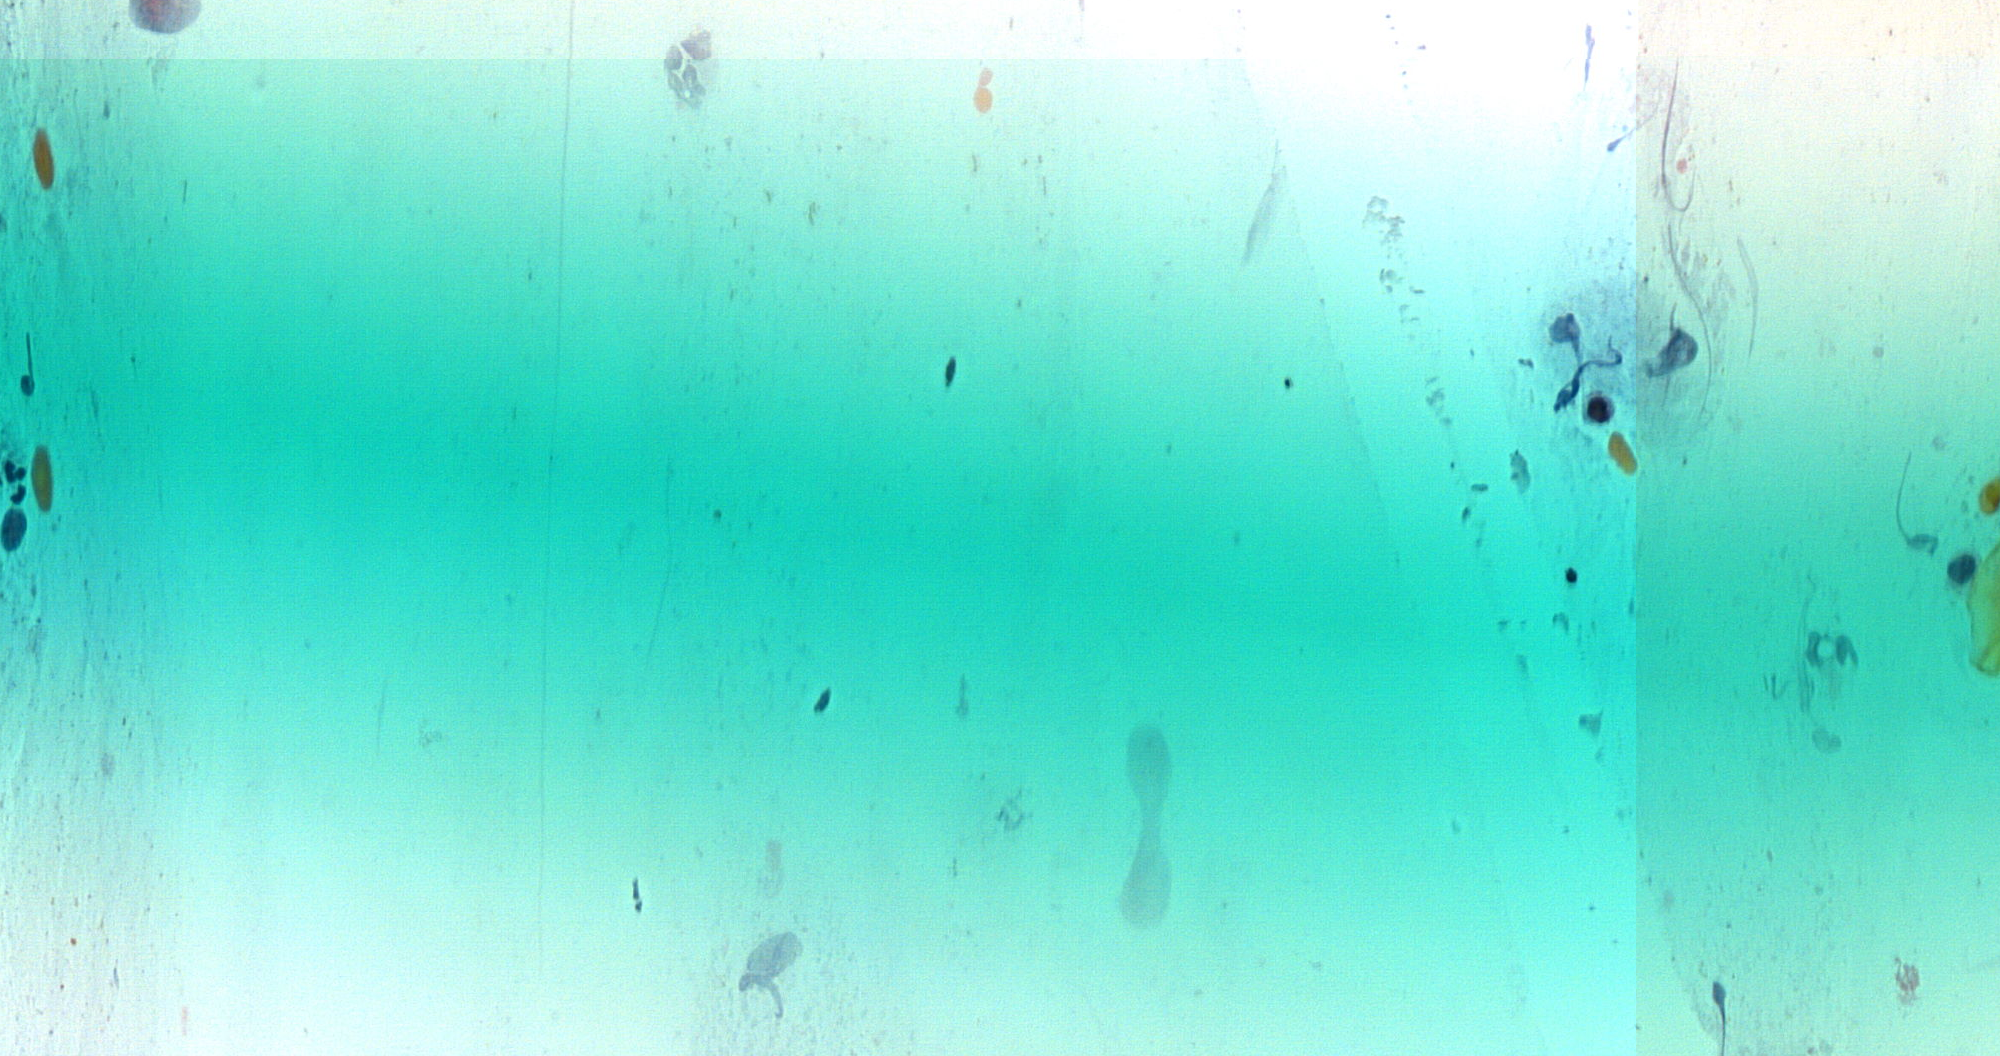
Digitized Pap smear, conventional preparation.
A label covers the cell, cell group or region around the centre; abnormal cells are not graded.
Screening result: not suitable for evaluation